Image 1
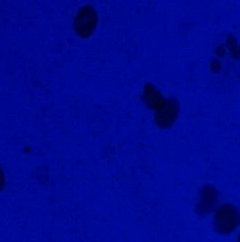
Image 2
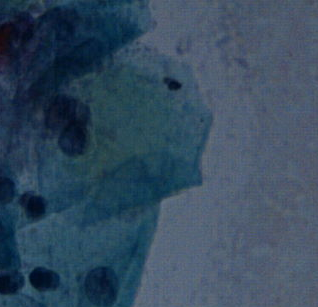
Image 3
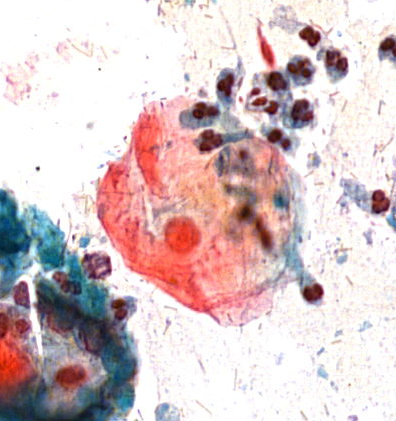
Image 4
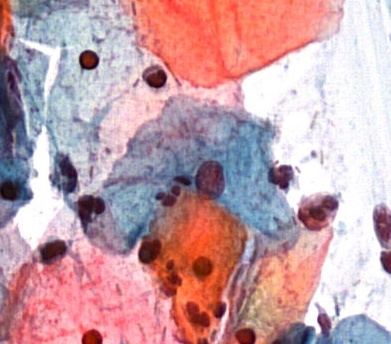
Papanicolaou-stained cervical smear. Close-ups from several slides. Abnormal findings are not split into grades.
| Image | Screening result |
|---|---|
| 1 | not suitable for evaluation |
| 2 | no epithelial abnormality (NILM) |
| 3 | no epithelial abnormality (NILM) |
| 4 | no epithelial abnormality (NILM) |